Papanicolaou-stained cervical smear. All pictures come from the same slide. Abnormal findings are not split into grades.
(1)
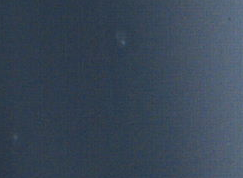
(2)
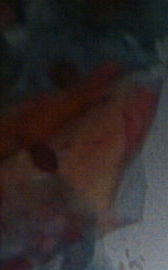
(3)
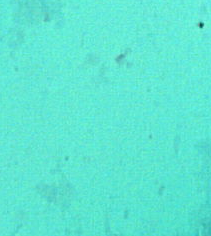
{"image_1": "not interpretable", "image_2": "not interpretable", "image_3": "not interpretable"}